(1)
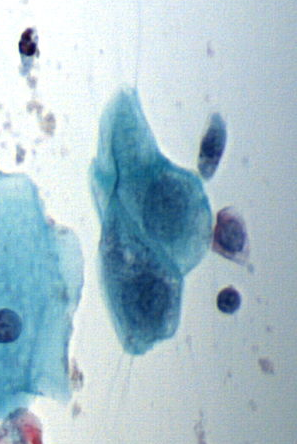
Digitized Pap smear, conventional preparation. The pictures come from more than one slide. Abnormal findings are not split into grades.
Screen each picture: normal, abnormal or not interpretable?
Seen here: abnormal epithelial cells.
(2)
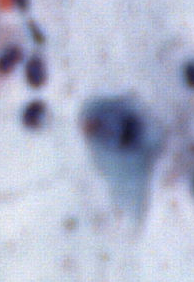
Interpretation: not interpretable.
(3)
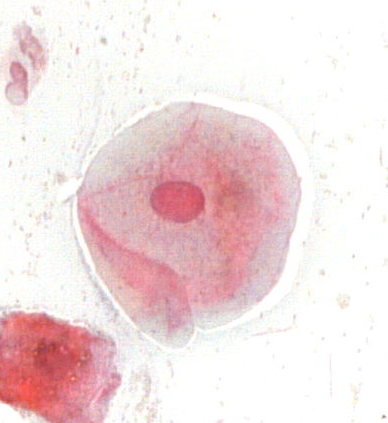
Read as negative for intraepithelial lesion or malignancy (NILM).